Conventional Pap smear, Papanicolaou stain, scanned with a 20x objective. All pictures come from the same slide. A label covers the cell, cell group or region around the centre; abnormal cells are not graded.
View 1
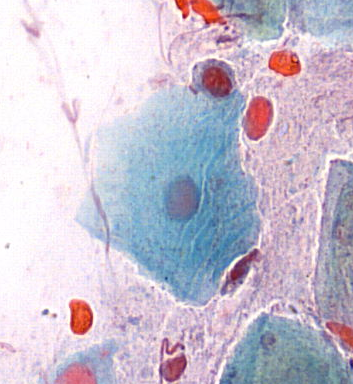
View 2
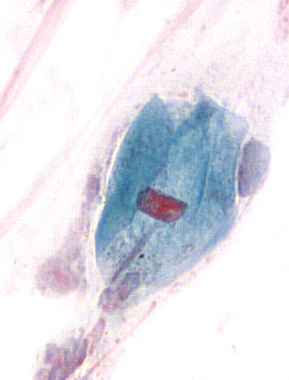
{"view_1": "normal cells (NILM)", "view_2": "normal cells (NILM)"}